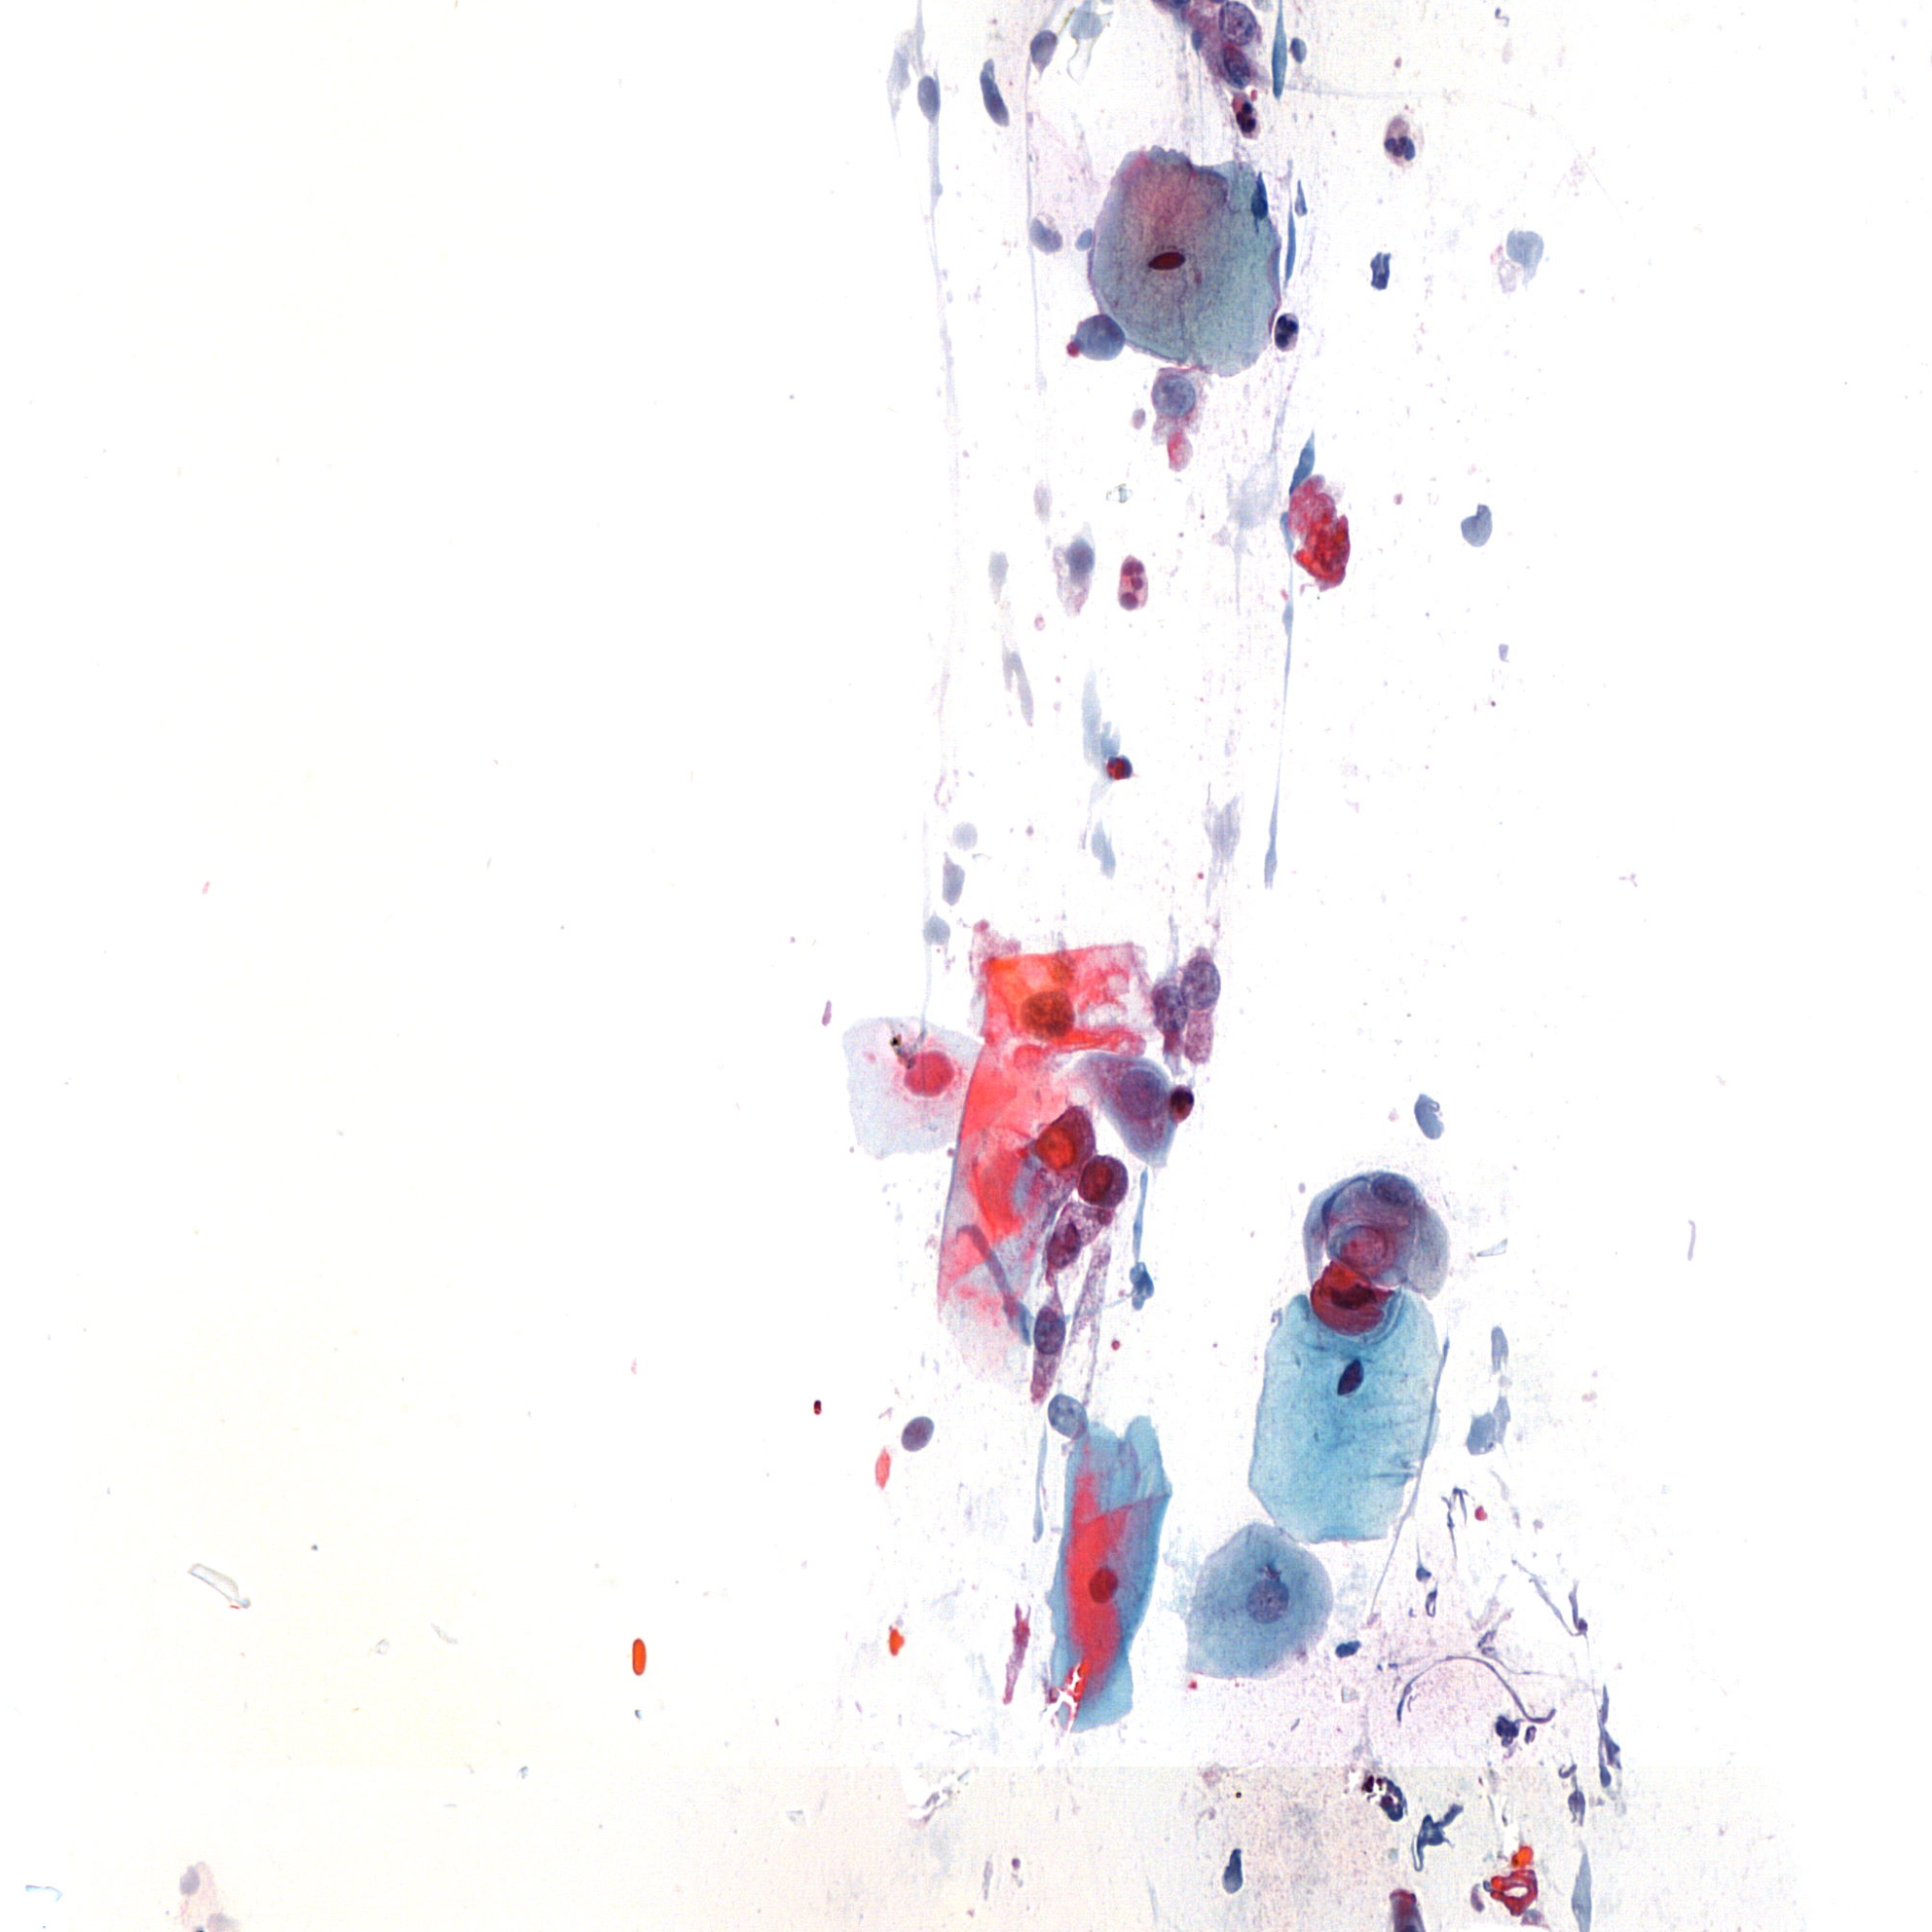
Cervical cytology (conventional smear), Papanicolaou stain.
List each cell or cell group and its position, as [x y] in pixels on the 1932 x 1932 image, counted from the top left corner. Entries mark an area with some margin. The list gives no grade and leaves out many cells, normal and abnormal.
Negative for intraepithelial lesion or malignancy (NILM): [1221 35]; [1187 257]; [1343 1359]; [1108 1568]; [1255 1609]